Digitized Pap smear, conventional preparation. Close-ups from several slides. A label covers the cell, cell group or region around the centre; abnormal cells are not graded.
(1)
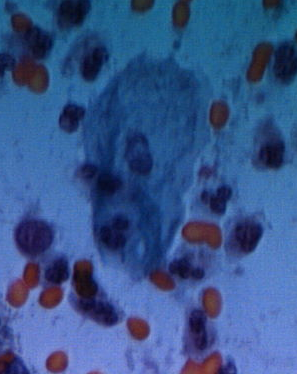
Classified as negative for intraepithelial lesion or malignancy (NILM).
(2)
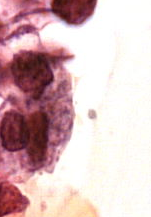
Read as epithelial cell abnormality.
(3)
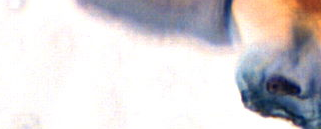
Interpretation: not suitable for evaluation.
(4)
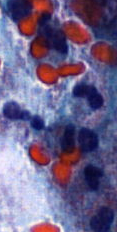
Not suitable for evaluation.
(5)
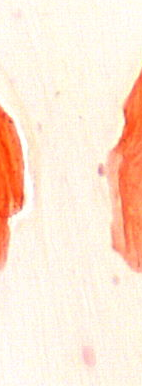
Seen here: not suitable for evaluation.
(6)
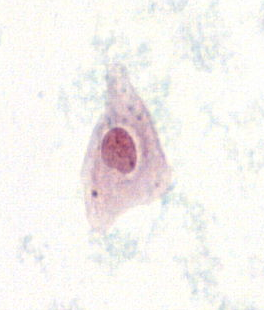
Interpretation: negative for intraepithelial lesion or malignancy (NILM).